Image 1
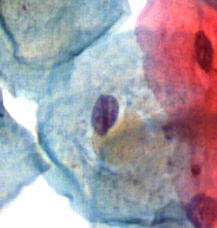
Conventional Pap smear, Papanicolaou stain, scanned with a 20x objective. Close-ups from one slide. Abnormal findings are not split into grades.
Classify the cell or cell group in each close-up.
Interpretation: no epithelial abnormality (NILM).
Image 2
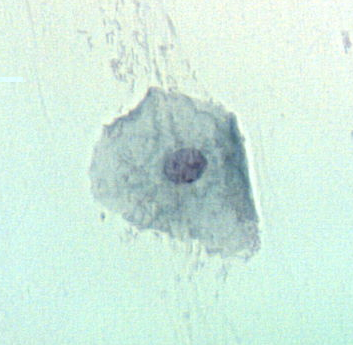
No epithelial abnormality (NILM).
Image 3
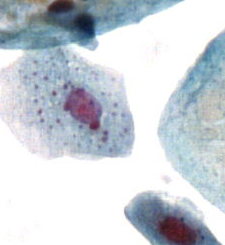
Classified as no epithelial abnormality (NILM).
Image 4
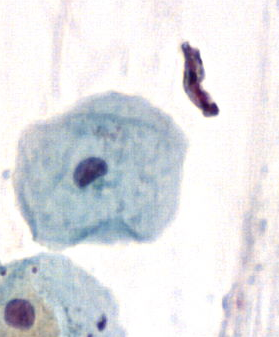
Read as no epithelial abnormality (NILM).
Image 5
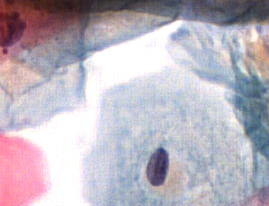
Read as no epithelial abnormality (NILM).